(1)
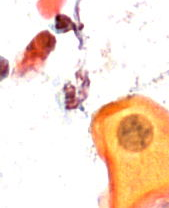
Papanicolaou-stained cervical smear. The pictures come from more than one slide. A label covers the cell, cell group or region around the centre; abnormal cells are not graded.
Interpretation: abnormal cells (epithelial cell abnormality).
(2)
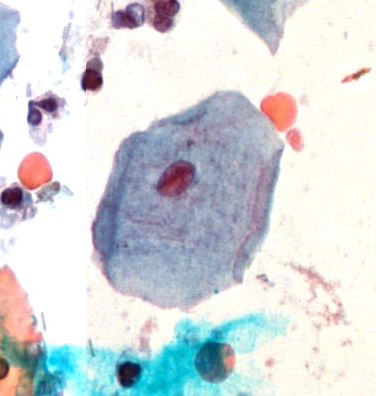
Normal cells (NILM).
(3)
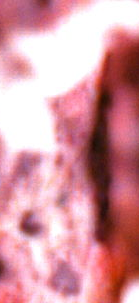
Classified as unsuitable for assessment.
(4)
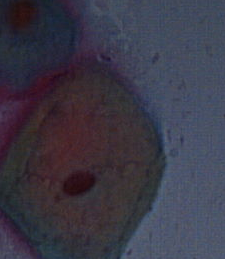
Interpretation: normal cells (NILM).